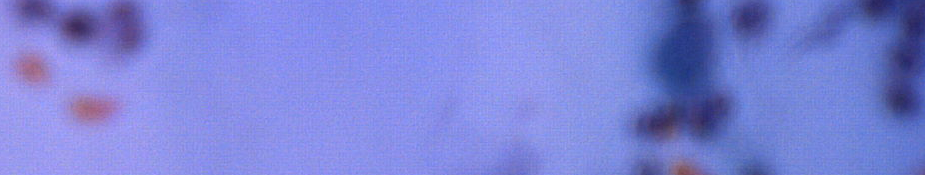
Digitized Pap smear, conventional preparation.
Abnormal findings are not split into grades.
Not suitable for evaluation.